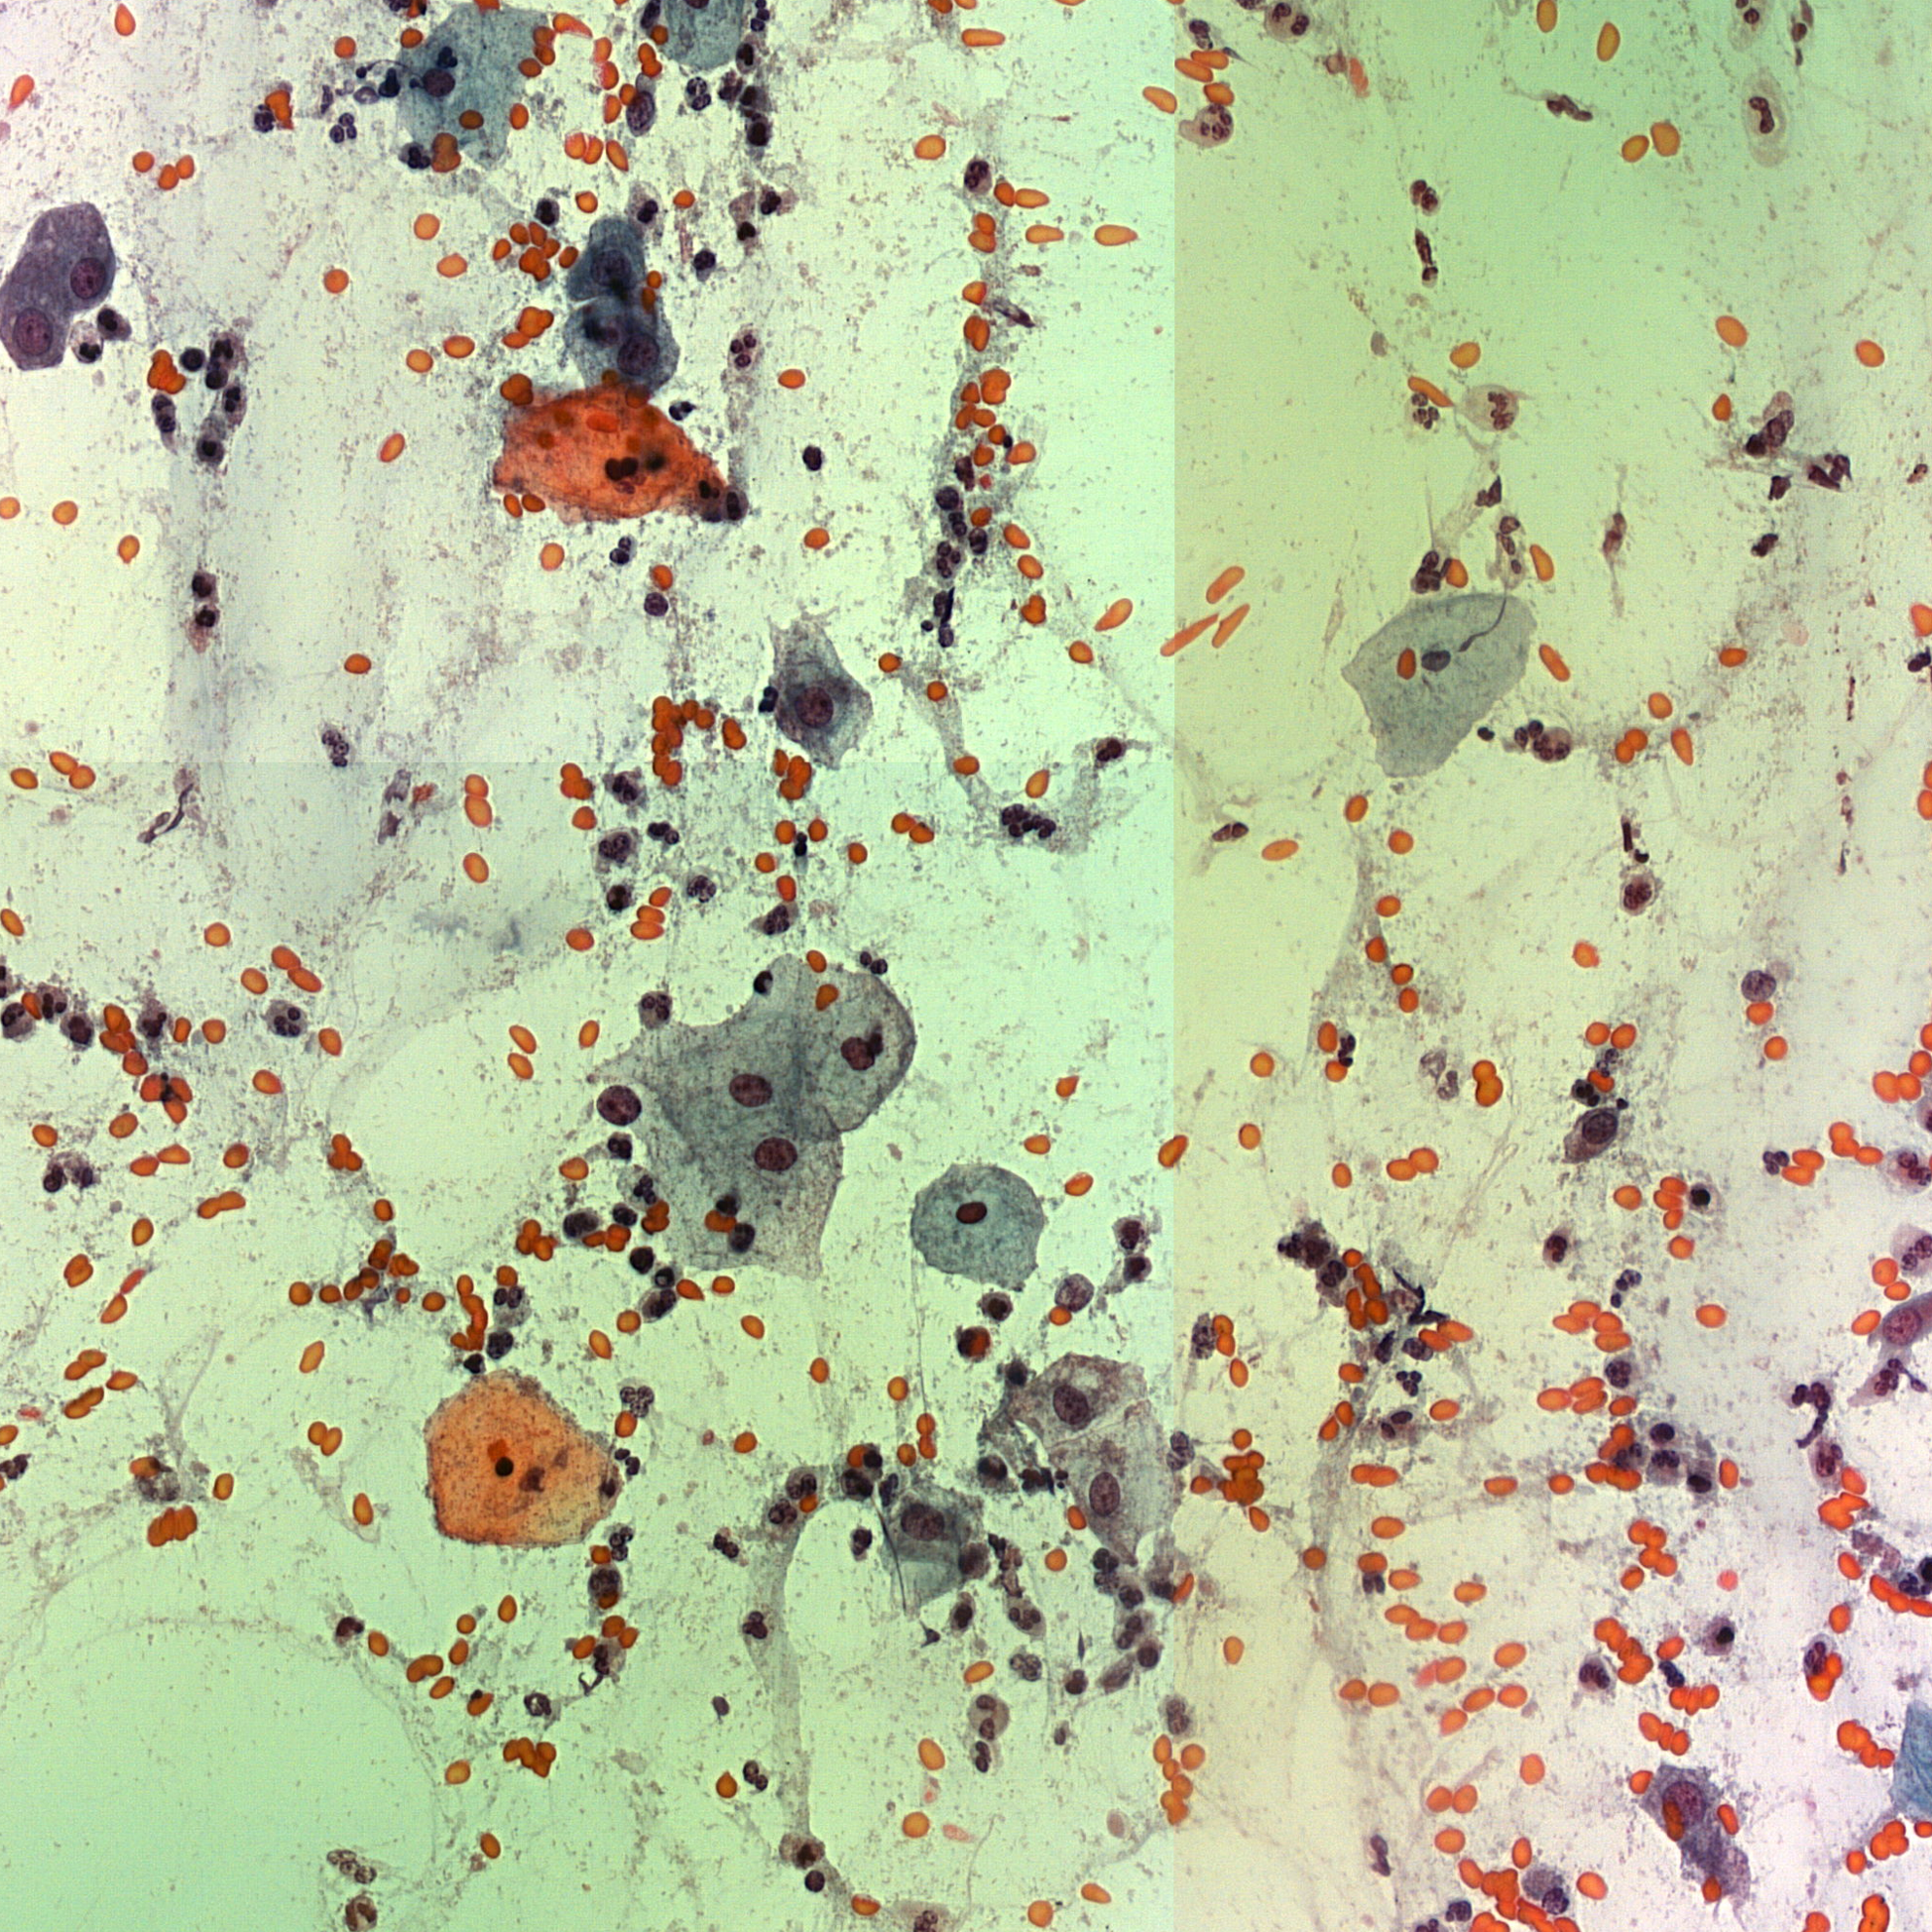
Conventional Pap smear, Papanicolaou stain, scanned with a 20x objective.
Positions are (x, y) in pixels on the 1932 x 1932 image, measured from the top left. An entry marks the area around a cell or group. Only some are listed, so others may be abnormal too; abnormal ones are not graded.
Normal cells (NILM): (450, 62); (736, 1064); (977, 1229); (520, 1457)
Not interpretable: (1921, 1769)